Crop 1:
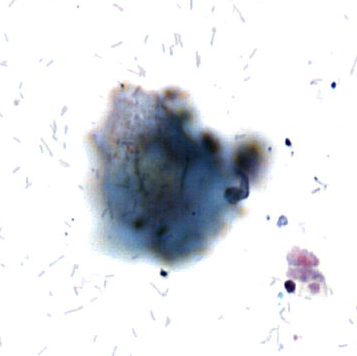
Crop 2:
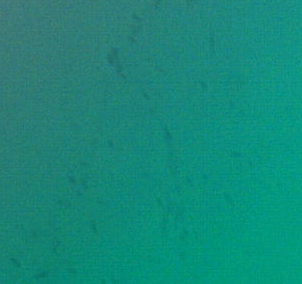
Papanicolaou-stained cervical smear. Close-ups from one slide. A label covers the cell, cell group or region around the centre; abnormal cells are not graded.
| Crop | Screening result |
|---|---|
| 1 | not suitable for evaluation |
| 2 | not suitable for evaluation |